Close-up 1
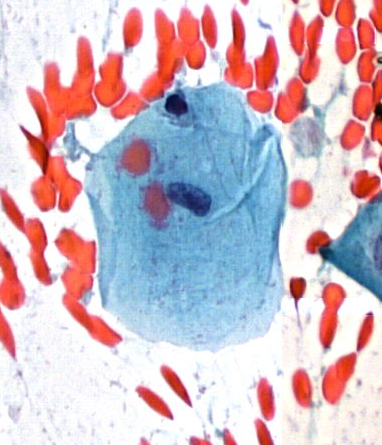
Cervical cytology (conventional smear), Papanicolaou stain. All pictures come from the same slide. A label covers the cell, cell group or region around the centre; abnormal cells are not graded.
Seen here: abnormal epithelial cells.
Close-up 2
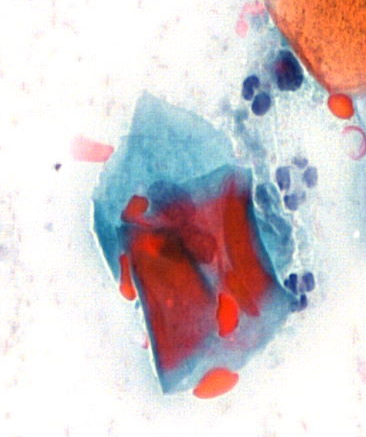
Interpretation: normal, NILM.
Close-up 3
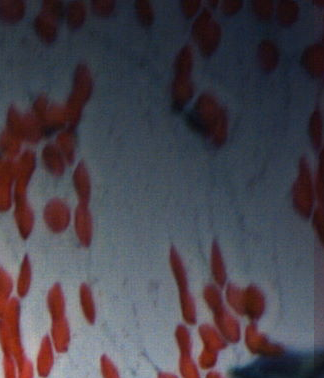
Interpretation: not suitable for evaluation.
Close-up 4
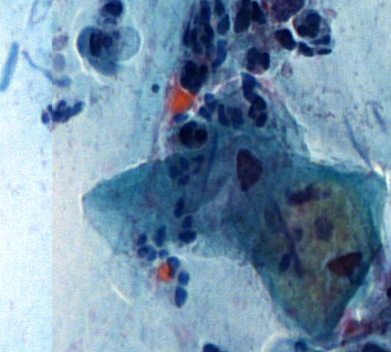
Read as normal, NILM.
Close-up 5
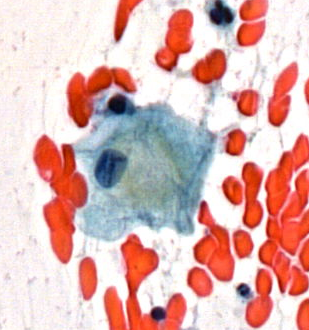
Classified as normal, NILM.
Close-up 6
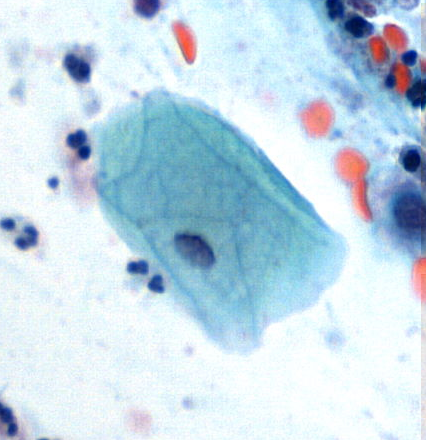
Interpretation: normal, NILM.